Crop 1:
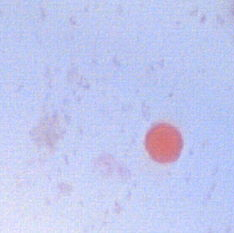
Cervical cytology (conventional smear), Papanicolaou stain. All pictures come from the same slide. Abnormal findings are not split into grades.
Unsuitable for assessment.
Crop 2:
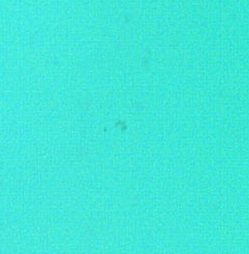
Unsuitable for assessment.
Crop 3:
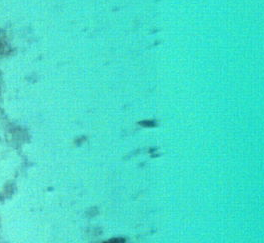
Seen here: unsuitable for assessment.
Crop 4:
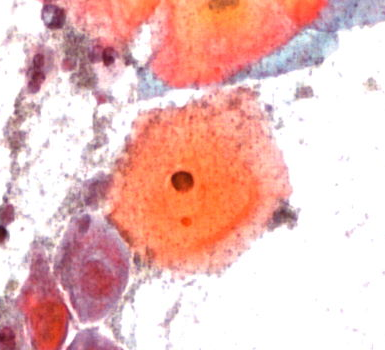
Classified as negative for intraepithelial lesion or malignancy (NILM).
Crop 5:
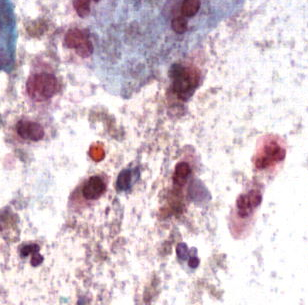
Unsuitable for assessment.
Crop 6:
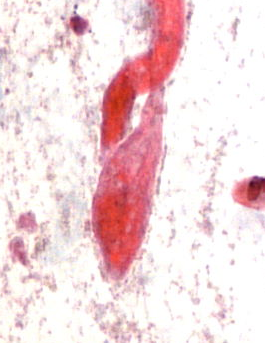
Read as unsuitable for assessment.
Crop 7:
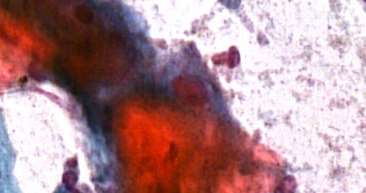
Classified as unsuitable for assessment.
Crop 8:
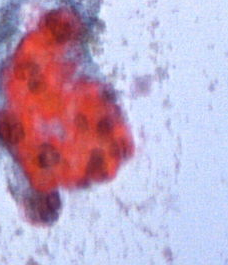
Classified as unsuitable for assessment.